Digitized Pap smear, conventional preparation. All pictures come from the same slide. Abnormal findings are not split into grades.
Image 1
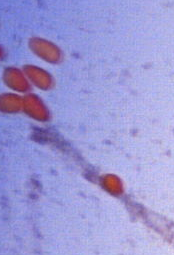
Read as not suitable for evaluation.
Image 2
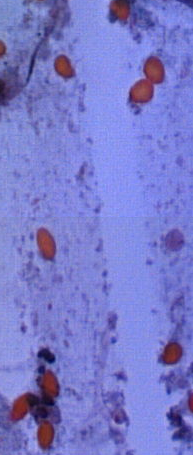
Classified as not suitable for evaluation.
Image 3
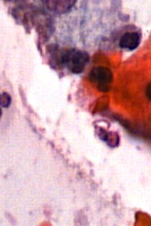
Read as not suitable for evaluation.
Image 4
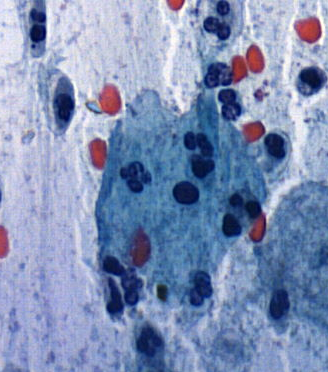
Interpretation: no epithelial abnormality (NILM).
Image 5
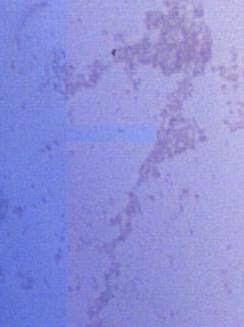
Classified as not suitable for evaluation.
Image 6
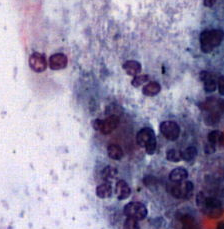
Classified as not suitable for evaluation.
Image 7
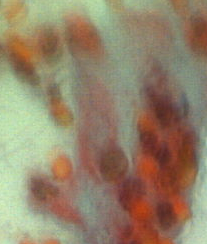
Read as not suitable for evaluation.
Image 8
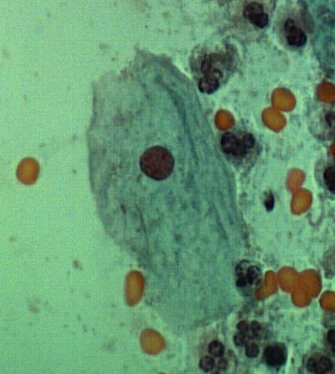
Classified as no epithelial abnormality (NILM).